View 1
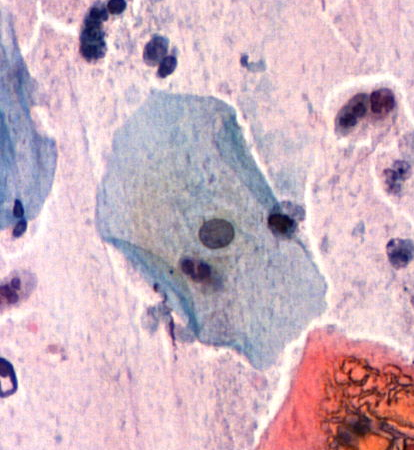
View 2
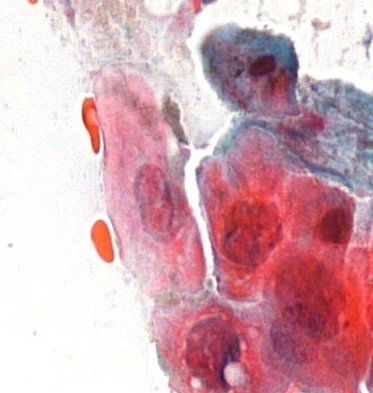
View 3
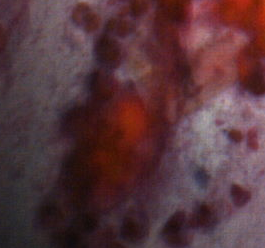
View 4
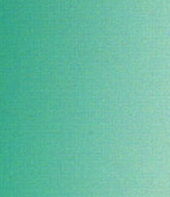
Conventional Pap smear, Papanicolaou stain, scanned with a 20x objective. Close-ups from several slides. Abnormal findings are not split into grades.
{"view_1": "normal cells (NILM)", "view_2": "abnormal cells (epithelial cell abnormality)", "view_3": "not interpretable", "view_4": "not interpretable"}